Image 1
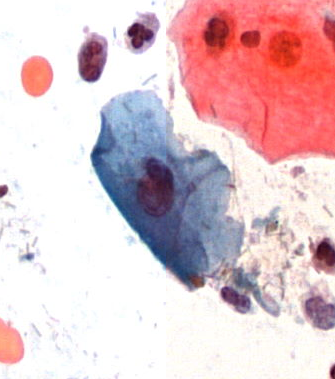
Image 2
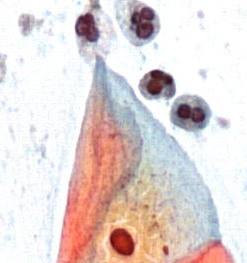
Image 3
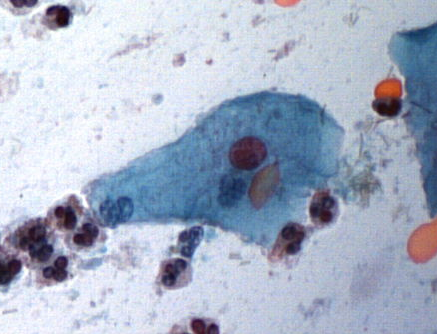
Papanicolaou-stained cervical smear.
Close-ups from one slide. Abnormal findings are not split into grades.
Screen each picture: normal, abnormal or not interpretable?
Image 1: normal, NILM
Image 2: unsuitable for assessment
Image 3: normal, NILM